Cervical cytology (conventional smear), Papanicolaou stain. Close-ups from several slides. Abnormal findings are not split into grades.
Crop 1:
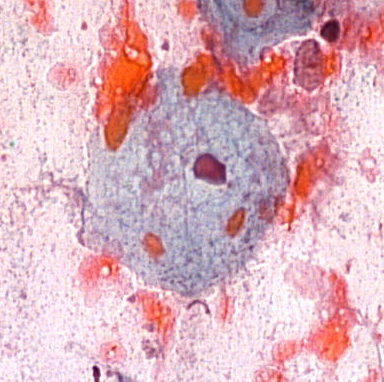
Screening result: normal cells (NILM)
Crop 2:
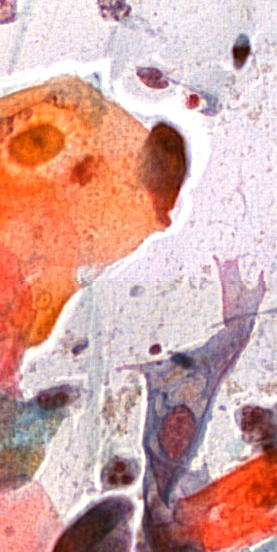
Screening result: abnormal epithelial cells
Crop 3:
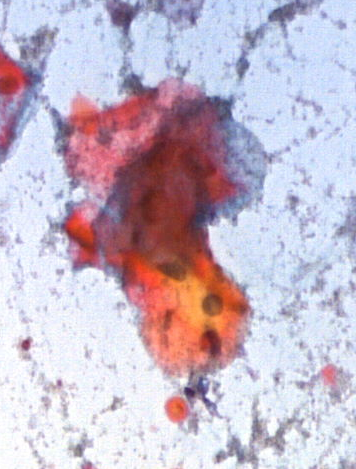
Screening result: unsuitable for assessment
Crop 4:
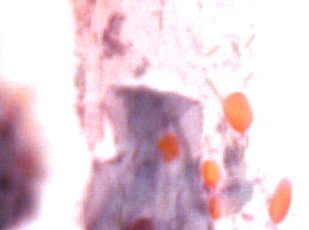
Screening result: unsuitable for assessment
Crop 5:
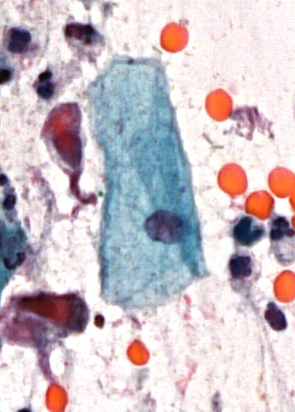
Screening result: normal cells (NILM)